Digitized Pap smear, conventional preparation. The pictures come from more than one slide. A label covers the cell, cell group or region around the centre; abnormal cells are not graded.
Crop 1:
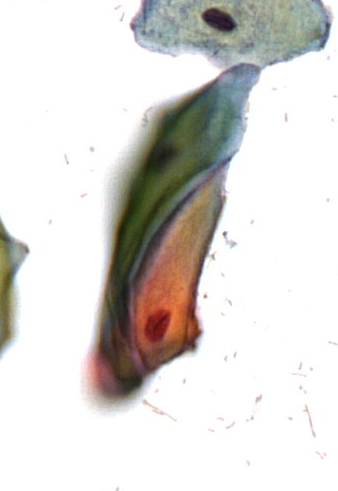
Screening result: not suitable for evaluation
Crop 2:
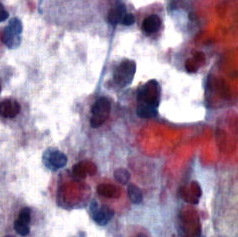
Screening result: not suitable for evaluation